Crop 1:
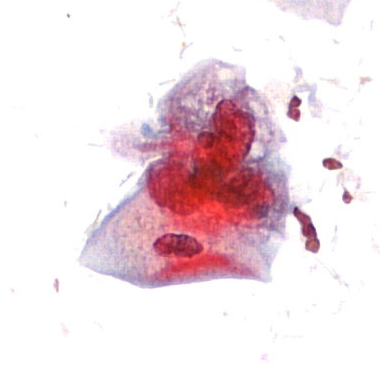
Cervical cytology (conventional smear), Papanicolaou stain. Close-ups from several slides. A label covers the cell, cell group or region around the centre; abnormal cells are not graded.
Read as epithelial cell abnormality.
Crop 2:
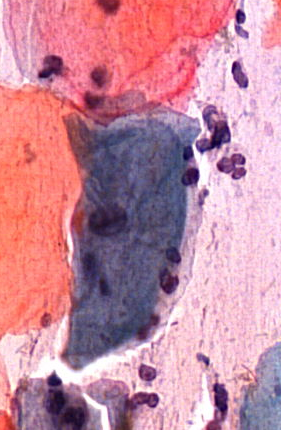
Read as normal cells (NILM).
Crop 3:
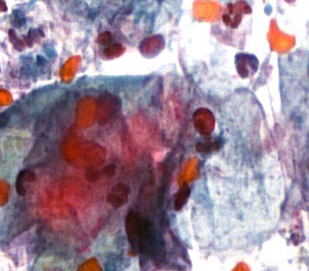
Seen here: not interpretable.
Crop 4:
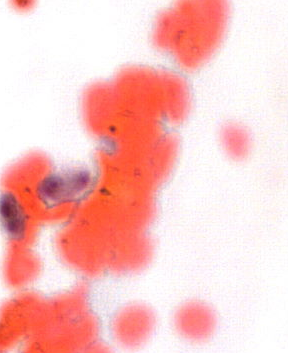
Not interpretable.